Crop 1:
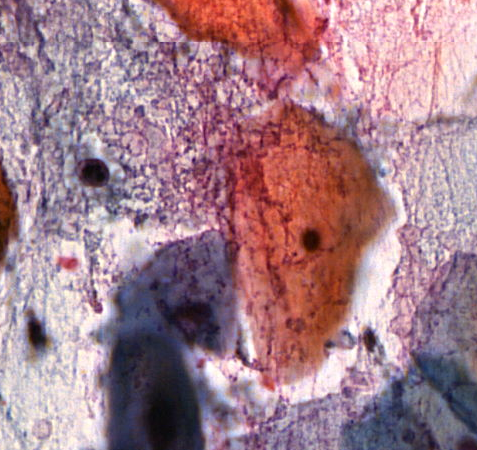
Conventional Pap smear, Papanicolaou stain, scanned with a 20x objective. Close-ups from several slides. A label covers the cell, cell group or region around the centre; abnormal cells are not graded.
{"screening_result": "not interpretable"}
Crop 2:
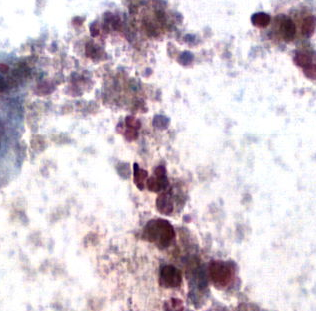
{"screening_result": "not interpretable"}
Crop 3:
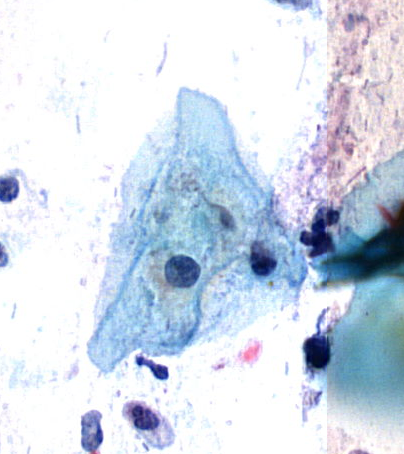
{"screening_result": "normal cells (NILM)"}
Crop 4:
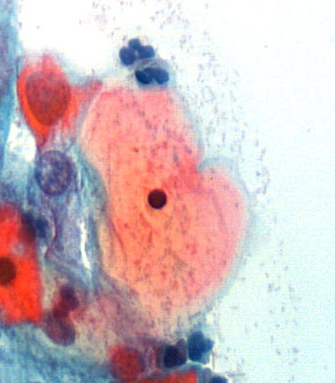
{"screening_result": "abnormal cells (epithelial cell abnormality)"}
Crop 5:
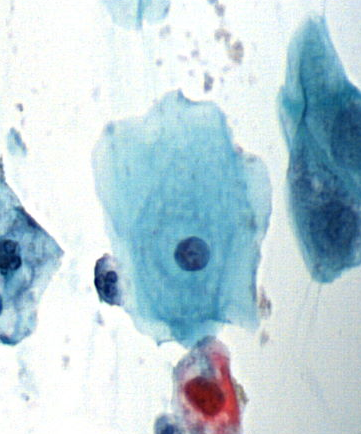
{"screening_result": "abnormal cells (epithelial cell abnormality)"}
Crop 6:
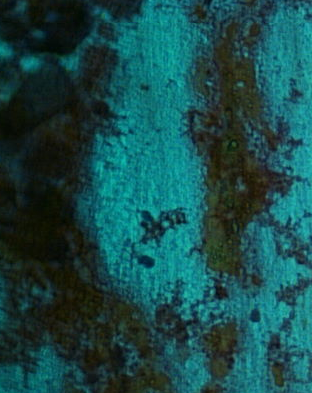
{"screening_result": "not interpretable"}